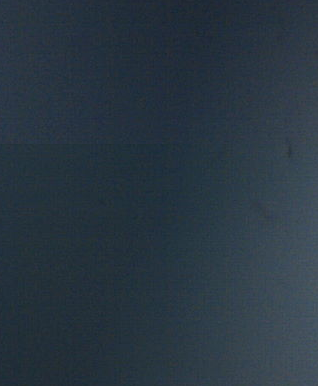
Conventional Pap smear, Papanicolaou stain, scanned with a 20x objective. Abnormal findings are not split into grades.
Classified as unsuitable for assessment.